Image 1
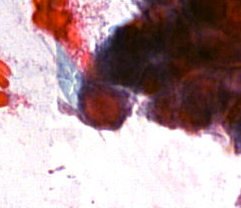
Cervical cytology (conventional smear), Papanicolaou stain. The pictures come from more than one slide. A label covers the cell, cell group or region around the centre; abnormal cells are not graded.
Screening result: abnormal cells (epithelial cell abnormality)
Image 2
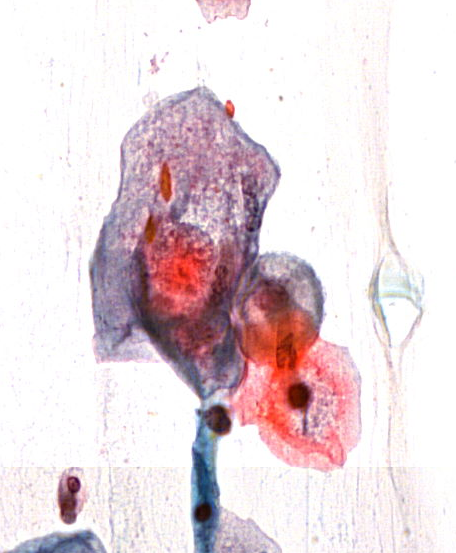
Screening result: abnormal cells (epithelial cell abnormality)
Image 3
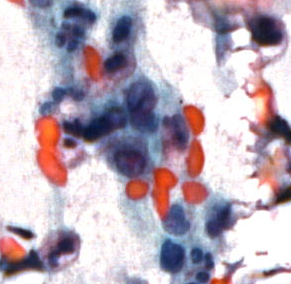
Screening result: abnormal cells (epithelial cell abnormality)
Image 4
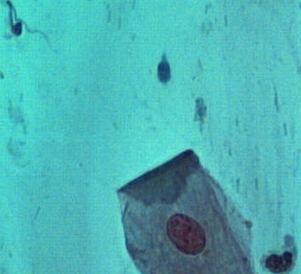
Screening result: negative for intraepithelial lesion or malignancy (NILM)